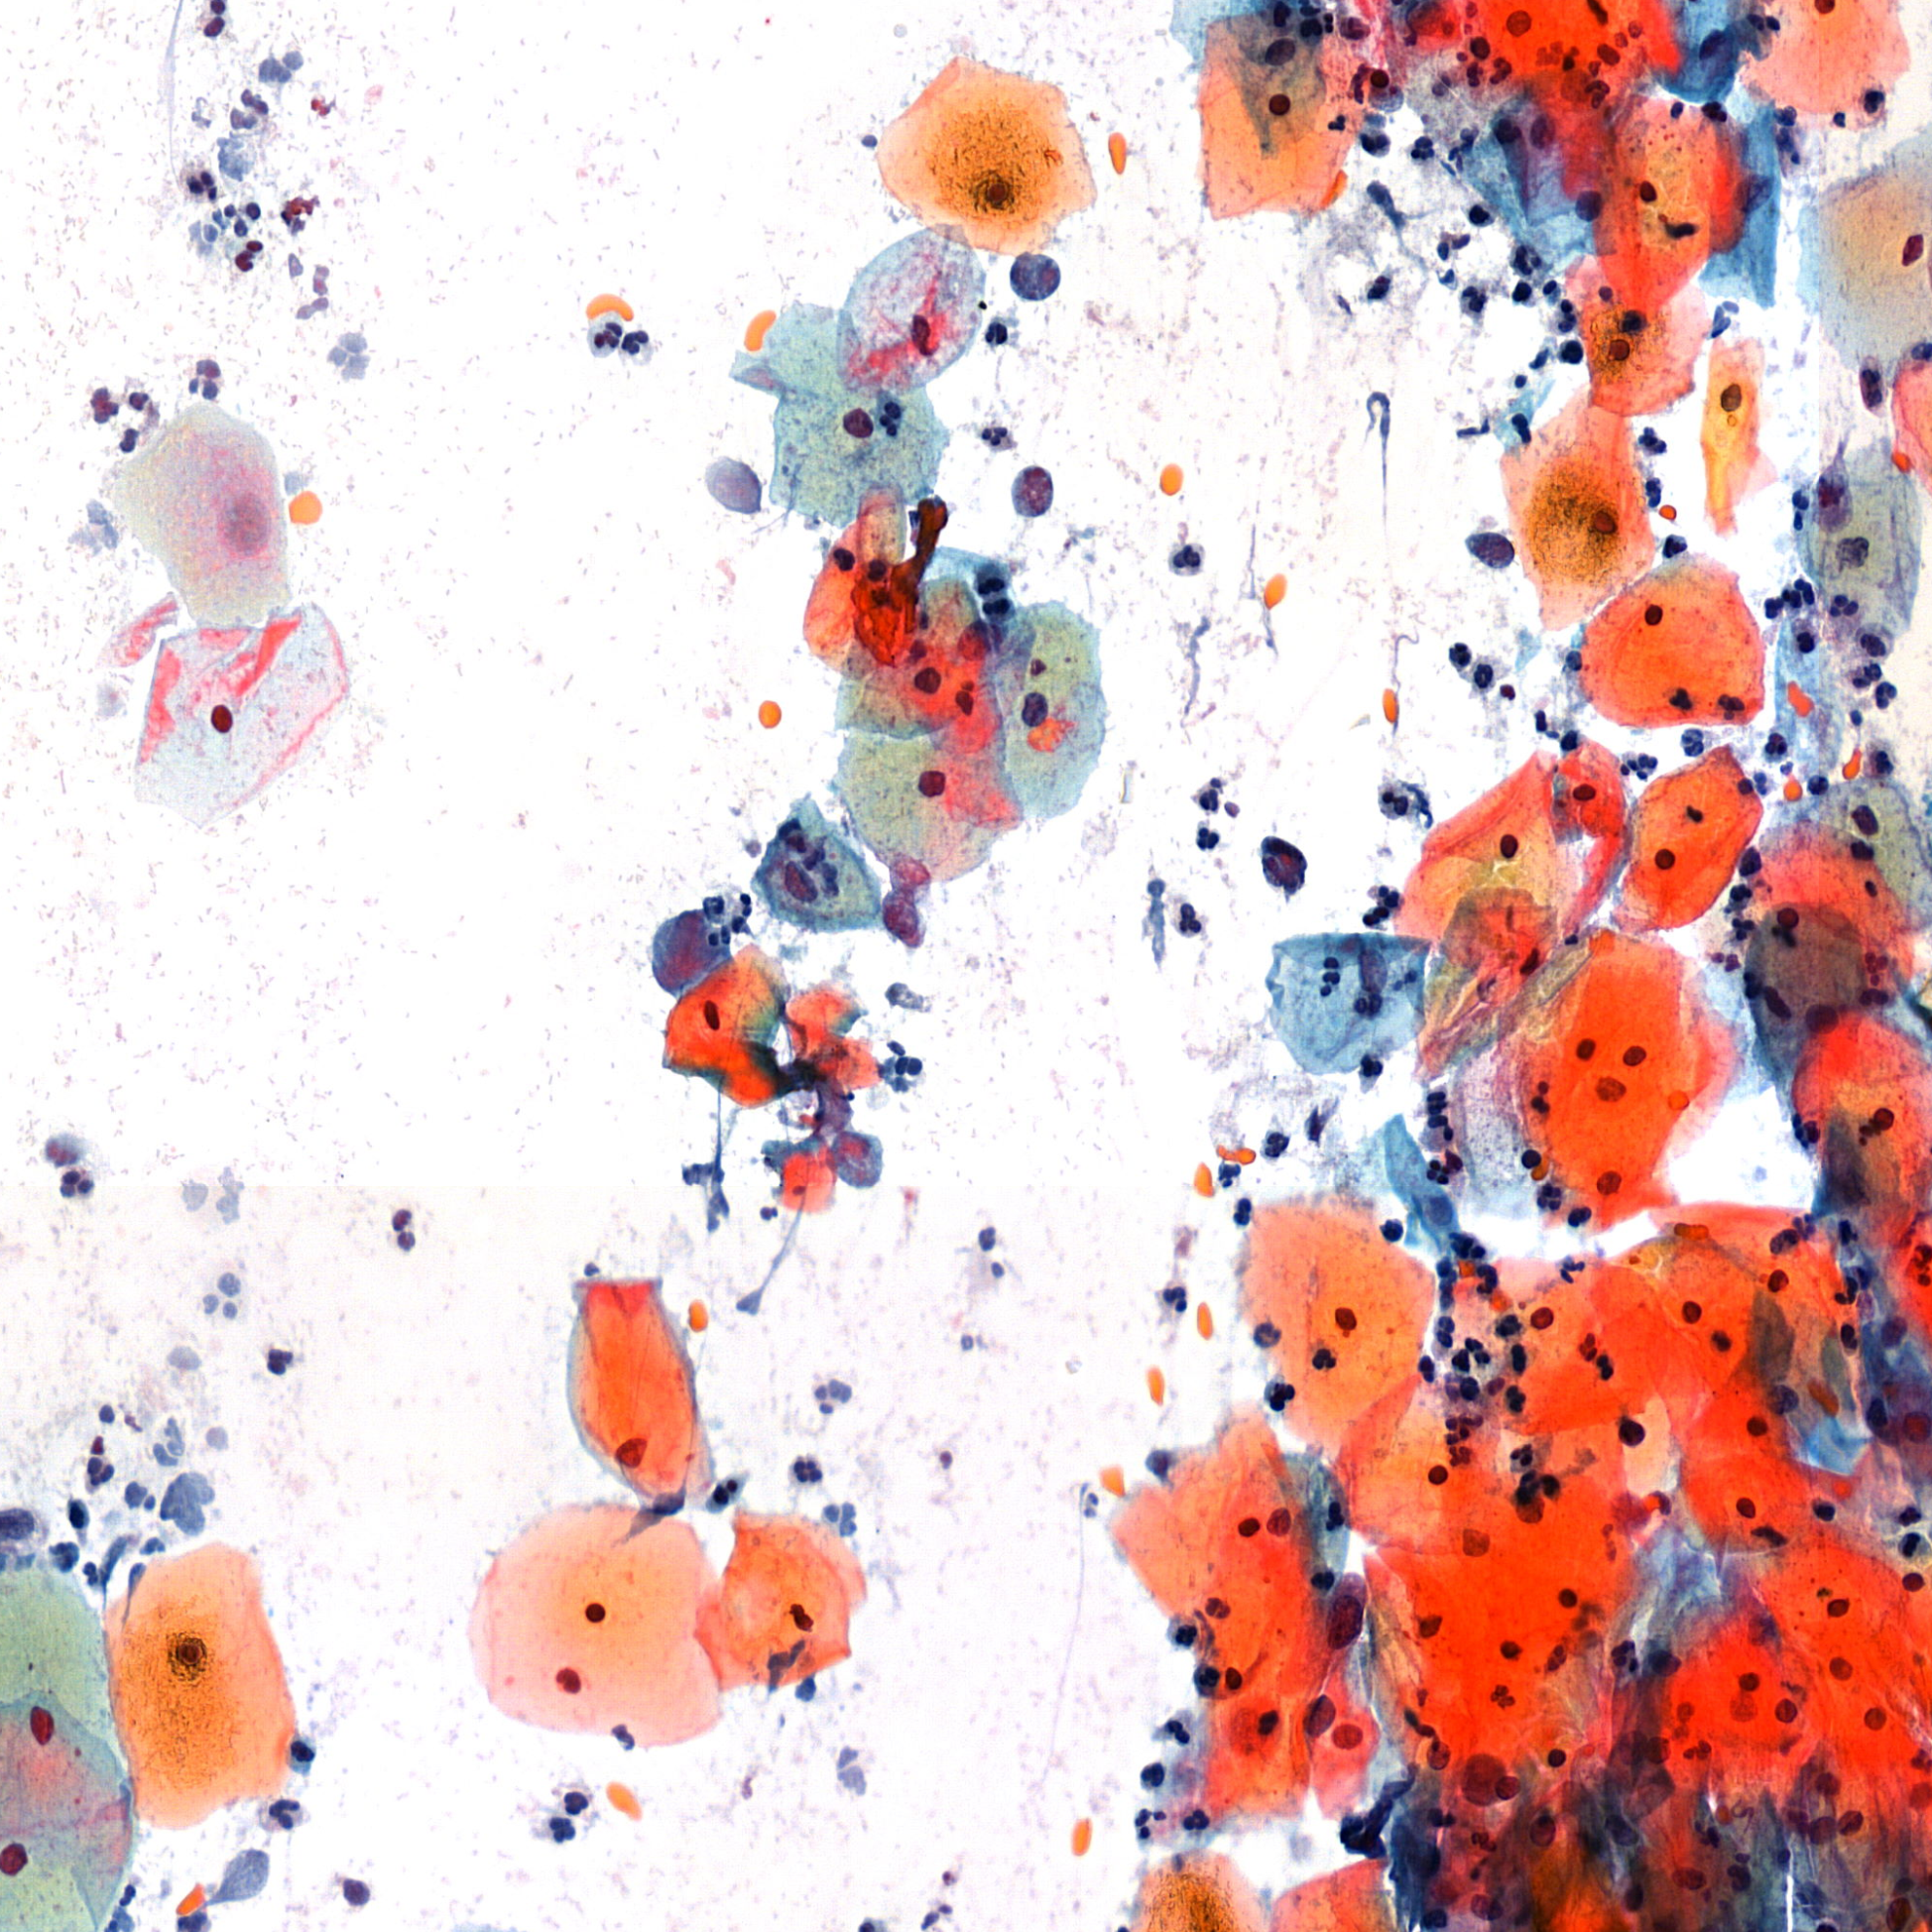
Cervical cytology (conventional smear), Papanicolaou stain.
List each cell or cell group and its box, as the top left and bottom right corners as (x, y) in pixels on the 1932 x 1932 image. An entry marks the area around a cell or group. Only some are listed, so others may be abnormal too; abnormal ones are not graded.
- (1718, 57), (1932, 447): normal, NILM
- (67, 330), (375, 675): unsuitable for assessment
- (1176, 840), (1533, 1160): unsuitable for assessment